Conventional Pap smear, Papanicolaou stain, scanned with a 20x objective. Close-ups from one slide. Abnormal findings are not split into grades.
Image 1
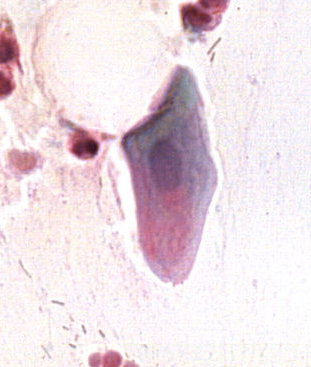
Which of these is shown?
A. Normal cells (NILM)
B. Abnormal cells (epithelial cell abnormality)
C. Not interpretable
A. Normal cells (NILM)
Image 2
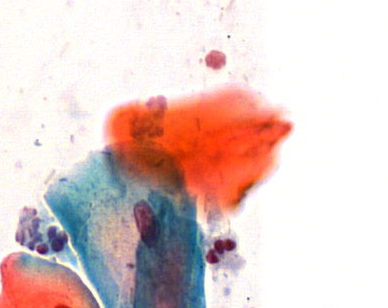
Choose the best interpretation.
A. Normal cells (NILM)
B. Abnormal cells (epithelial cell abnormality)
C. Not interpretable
A. Normal cells (NILM)